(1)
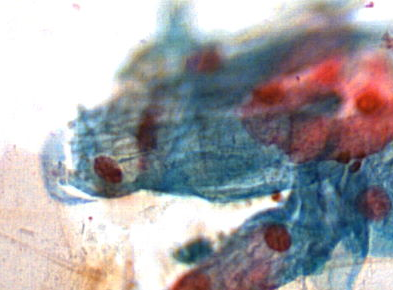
Digitized Pap smear, conventional preparation.
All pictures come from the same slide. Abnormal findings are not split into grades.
Seen here: normal cells (NILM).
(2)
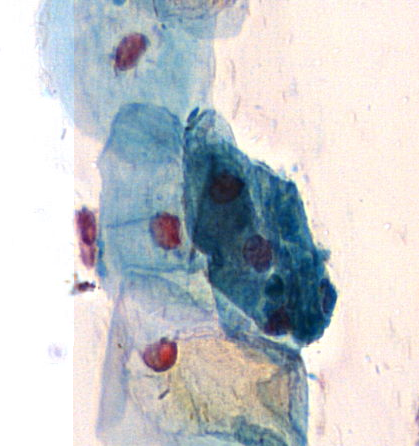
Normal cells (NILM).
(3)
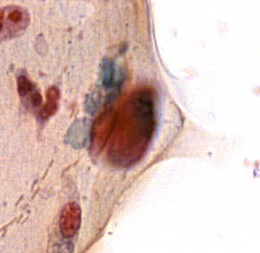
Unsuitable for assessment.
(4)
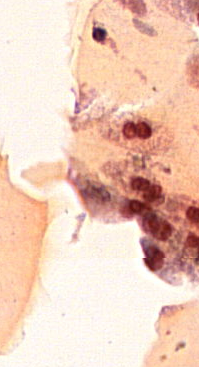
Epithelial cell abnormality.
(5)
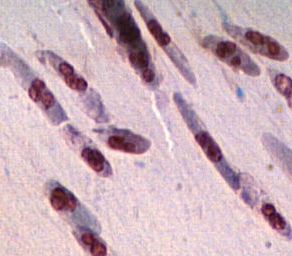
Classified as unsuitable for assessment.
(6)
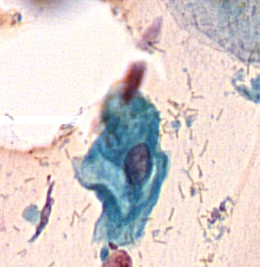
Classified as normal cells (NILM).
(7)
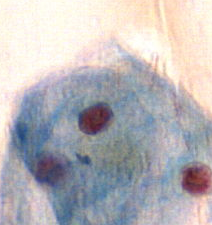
Interpretation: normal cells (NILM).
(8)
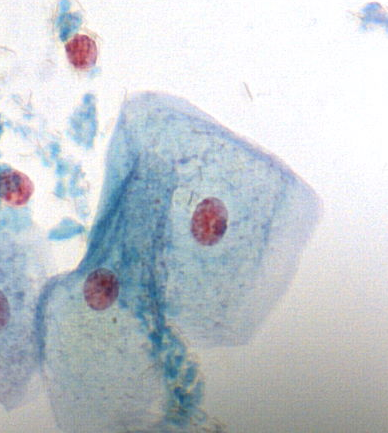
Classified as normal cells (NILM).